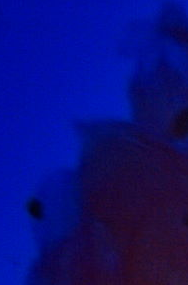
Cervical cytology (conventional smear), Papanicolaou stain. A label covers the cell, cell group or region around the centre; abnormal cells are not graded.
Unsuitable for assessment.